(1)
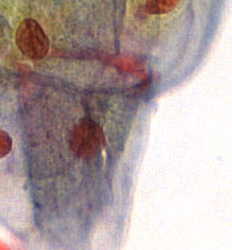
Cervical cytology (conventional smear), Papanicolaou stain.
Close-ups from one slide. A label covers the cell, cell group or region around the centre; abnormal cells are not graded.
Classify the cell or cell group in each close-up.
Classified as negative for intraepithelial lesion or malignancy (NILM).
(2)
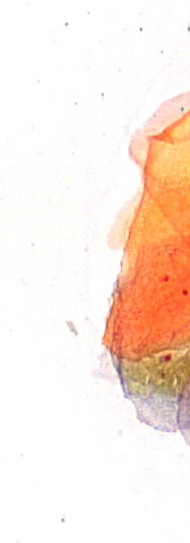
Read as not suitable for evaluation.
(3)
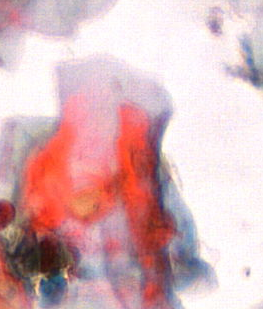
Not suitable for evaluation.
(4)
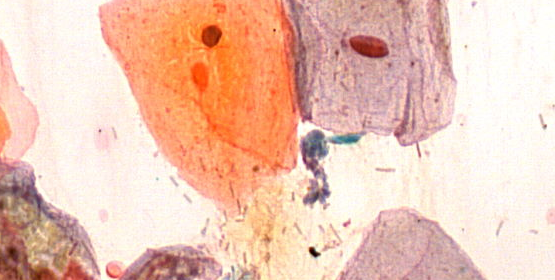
Negative for intraepithelial lesion or malignancy (NILM).
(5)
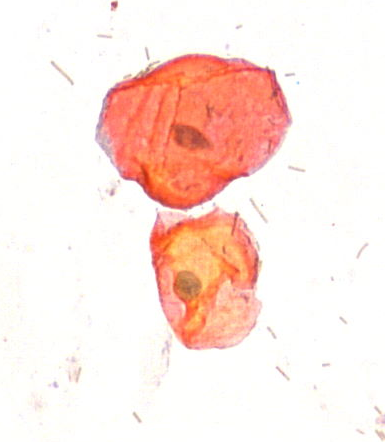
Interpretation: negative for intraepithelial lesion or malignancy (NILM).